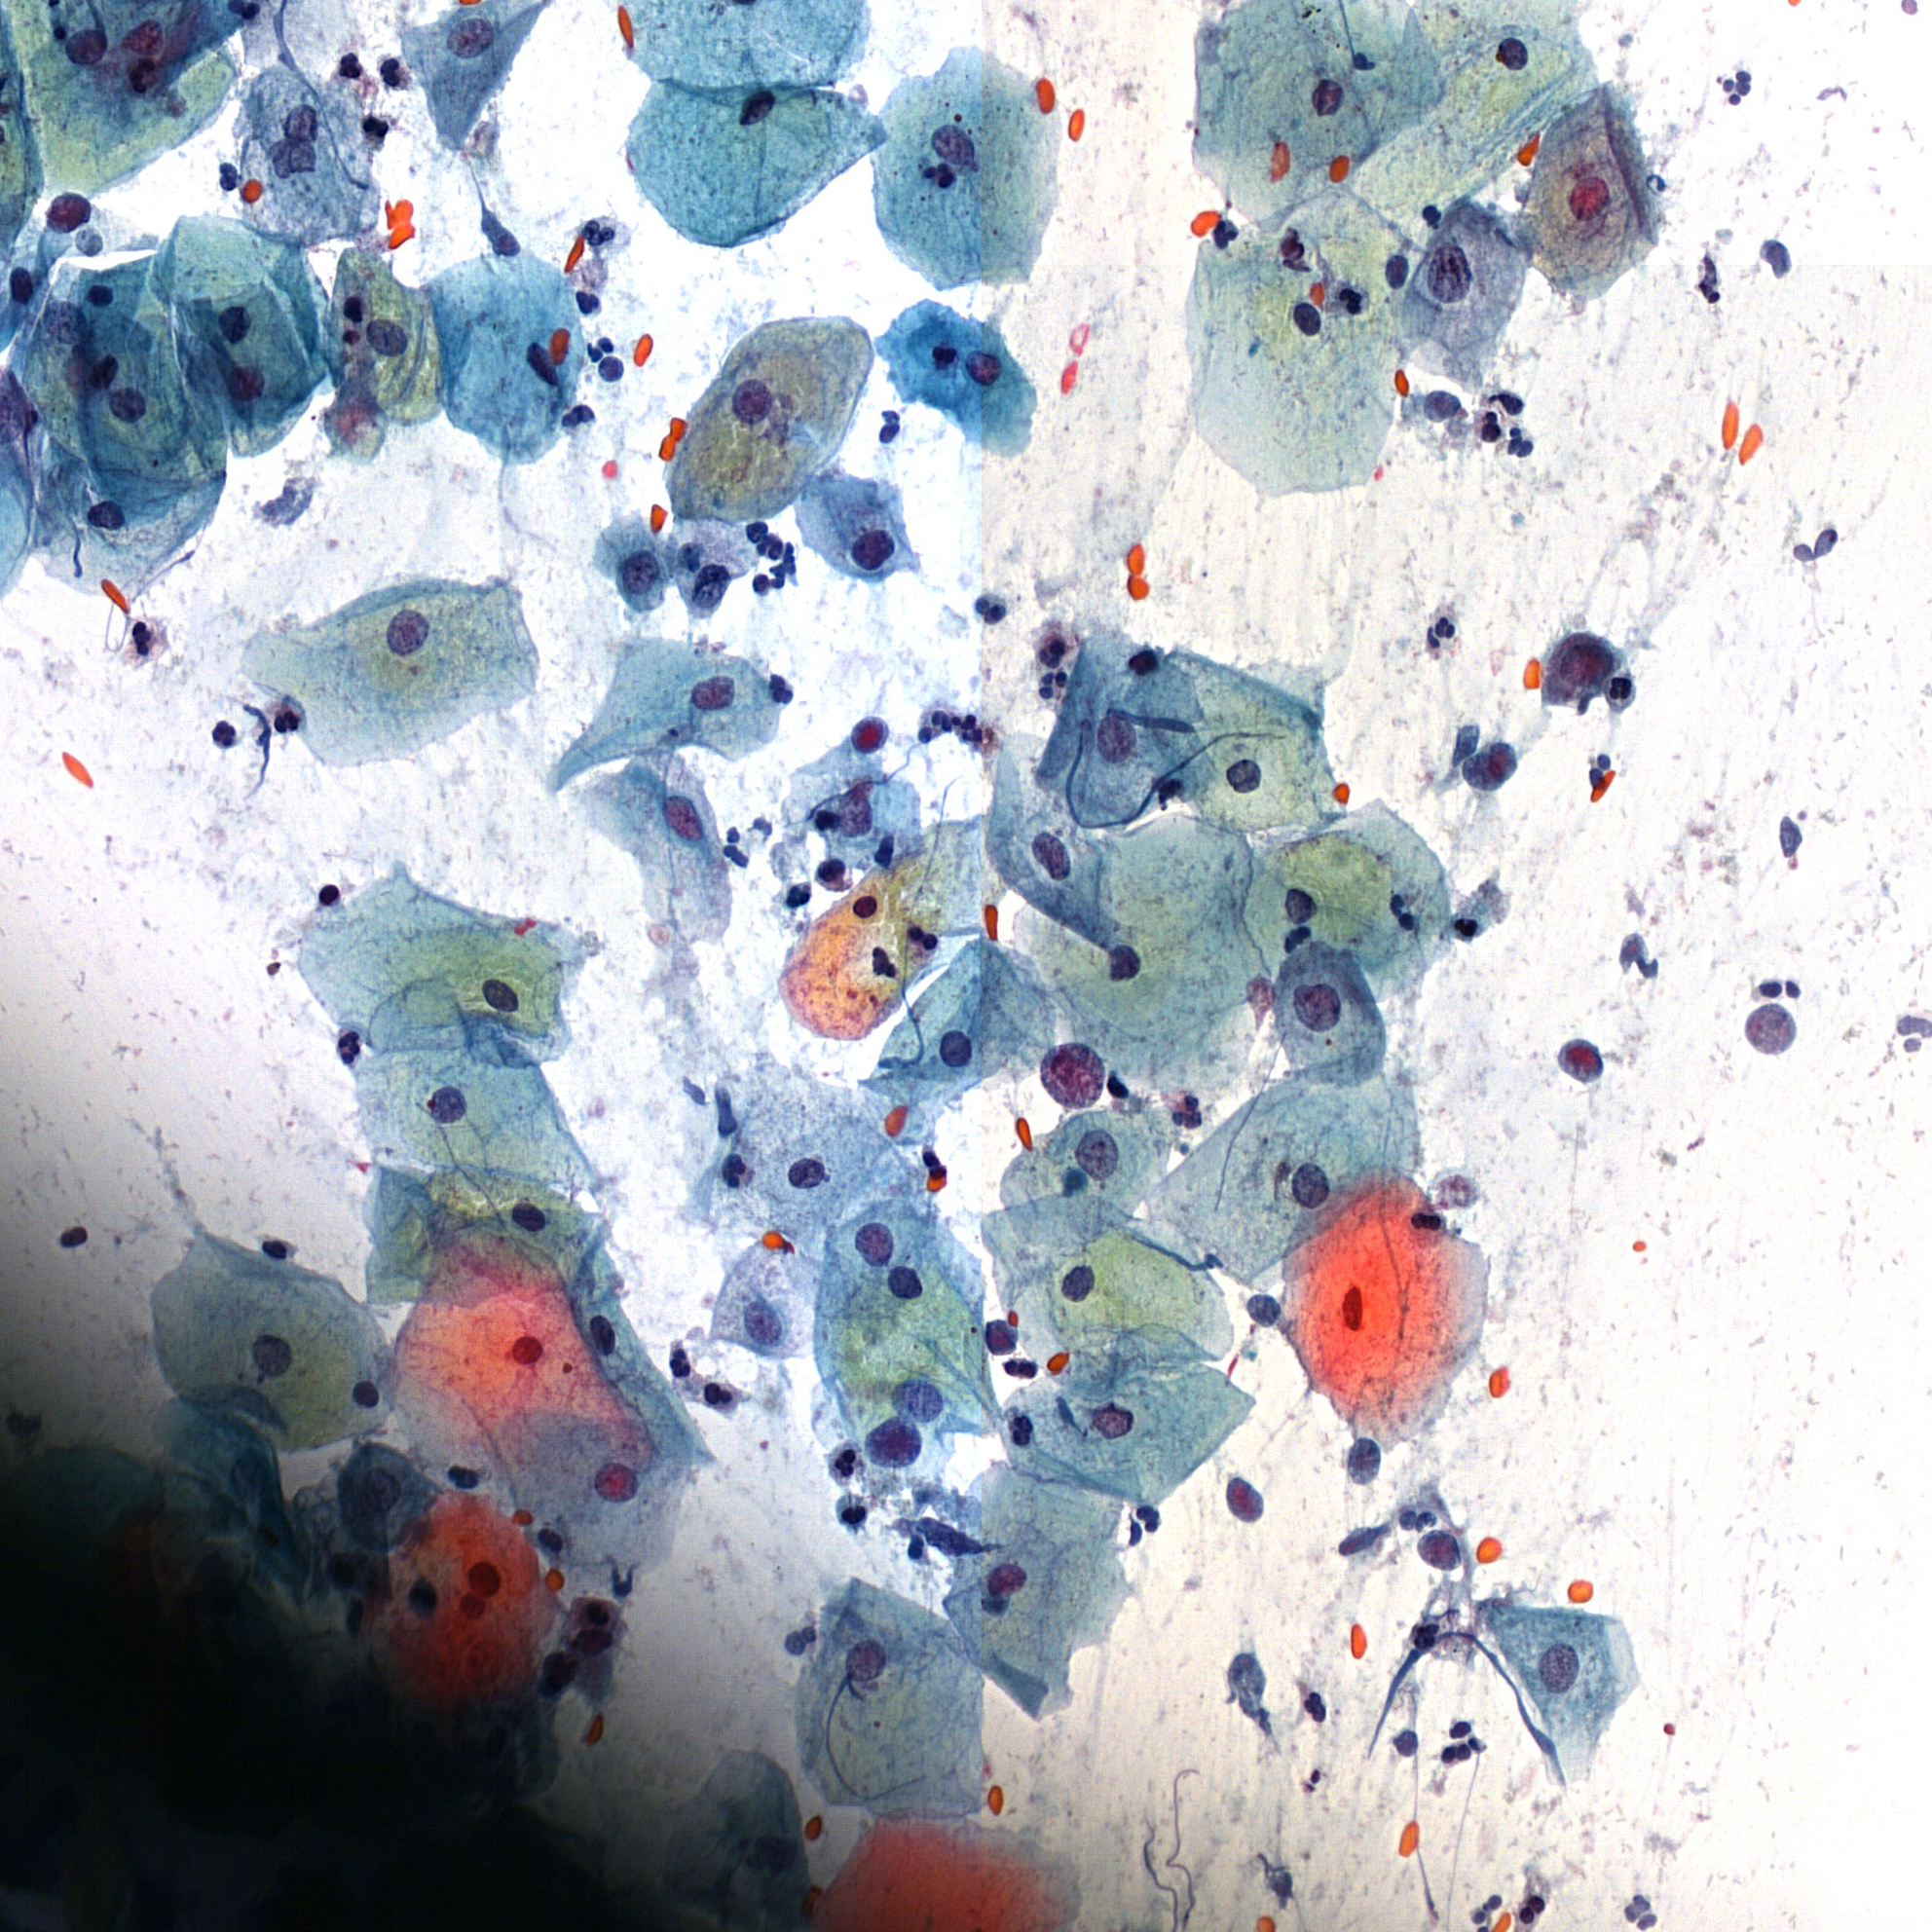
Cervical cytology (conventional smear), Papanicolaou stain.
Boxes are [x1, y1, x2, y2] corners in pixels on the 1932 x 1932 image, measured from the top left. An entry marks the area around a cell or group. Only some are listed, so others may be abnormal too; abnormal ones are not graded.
Normal, NILM at [309, 0, 625, 225]
Epithelial cell abnormality at [793, 231, 1120, 539]
Epithelial cell abnormality at [506, 546, 873, 849]
Epithelial cell abnormality at [506, 676, 805, 995]